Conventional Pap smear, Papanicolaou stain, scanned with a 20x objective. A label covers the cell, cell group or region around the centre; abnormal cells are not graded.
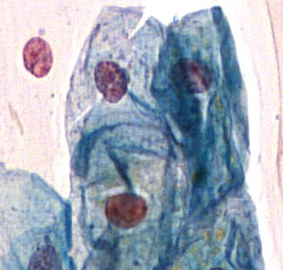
Classified as normal, NILM.